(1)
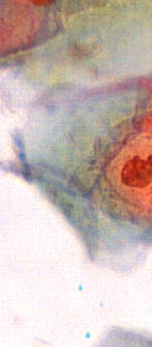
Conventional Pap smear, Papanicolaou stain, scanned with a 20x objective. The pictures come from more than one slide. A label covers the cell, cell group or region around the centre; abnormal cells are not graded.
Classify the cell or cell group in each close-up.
Read as unsuitable for assessment.
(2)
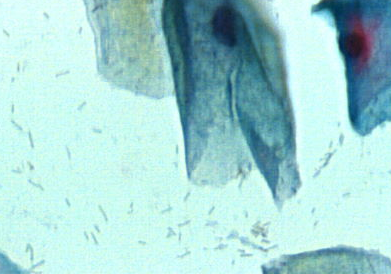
Classified as unsuitable for assessment.
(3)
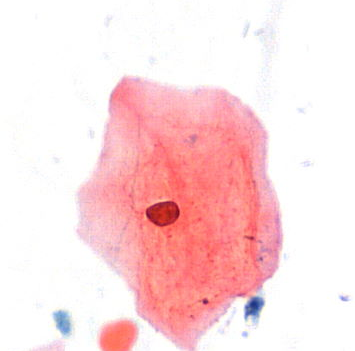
Classified as normal cells (NILM).
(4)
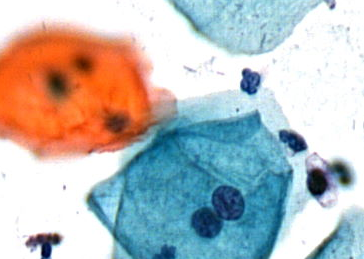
Read as normal cells (NILM).